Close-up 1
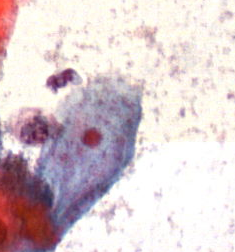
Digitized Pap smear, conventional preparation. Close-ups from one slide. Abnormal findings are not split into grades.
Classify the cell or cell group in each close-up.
Classified as negative for intraepithelial lesion or malignancy (NILM).
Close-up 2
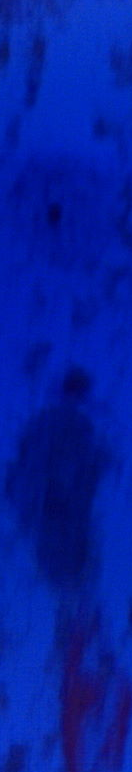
Unsuitable for assessment.
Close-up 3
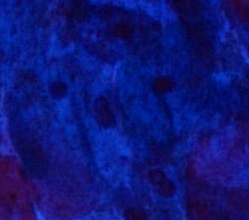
Unsuitable for assessment.